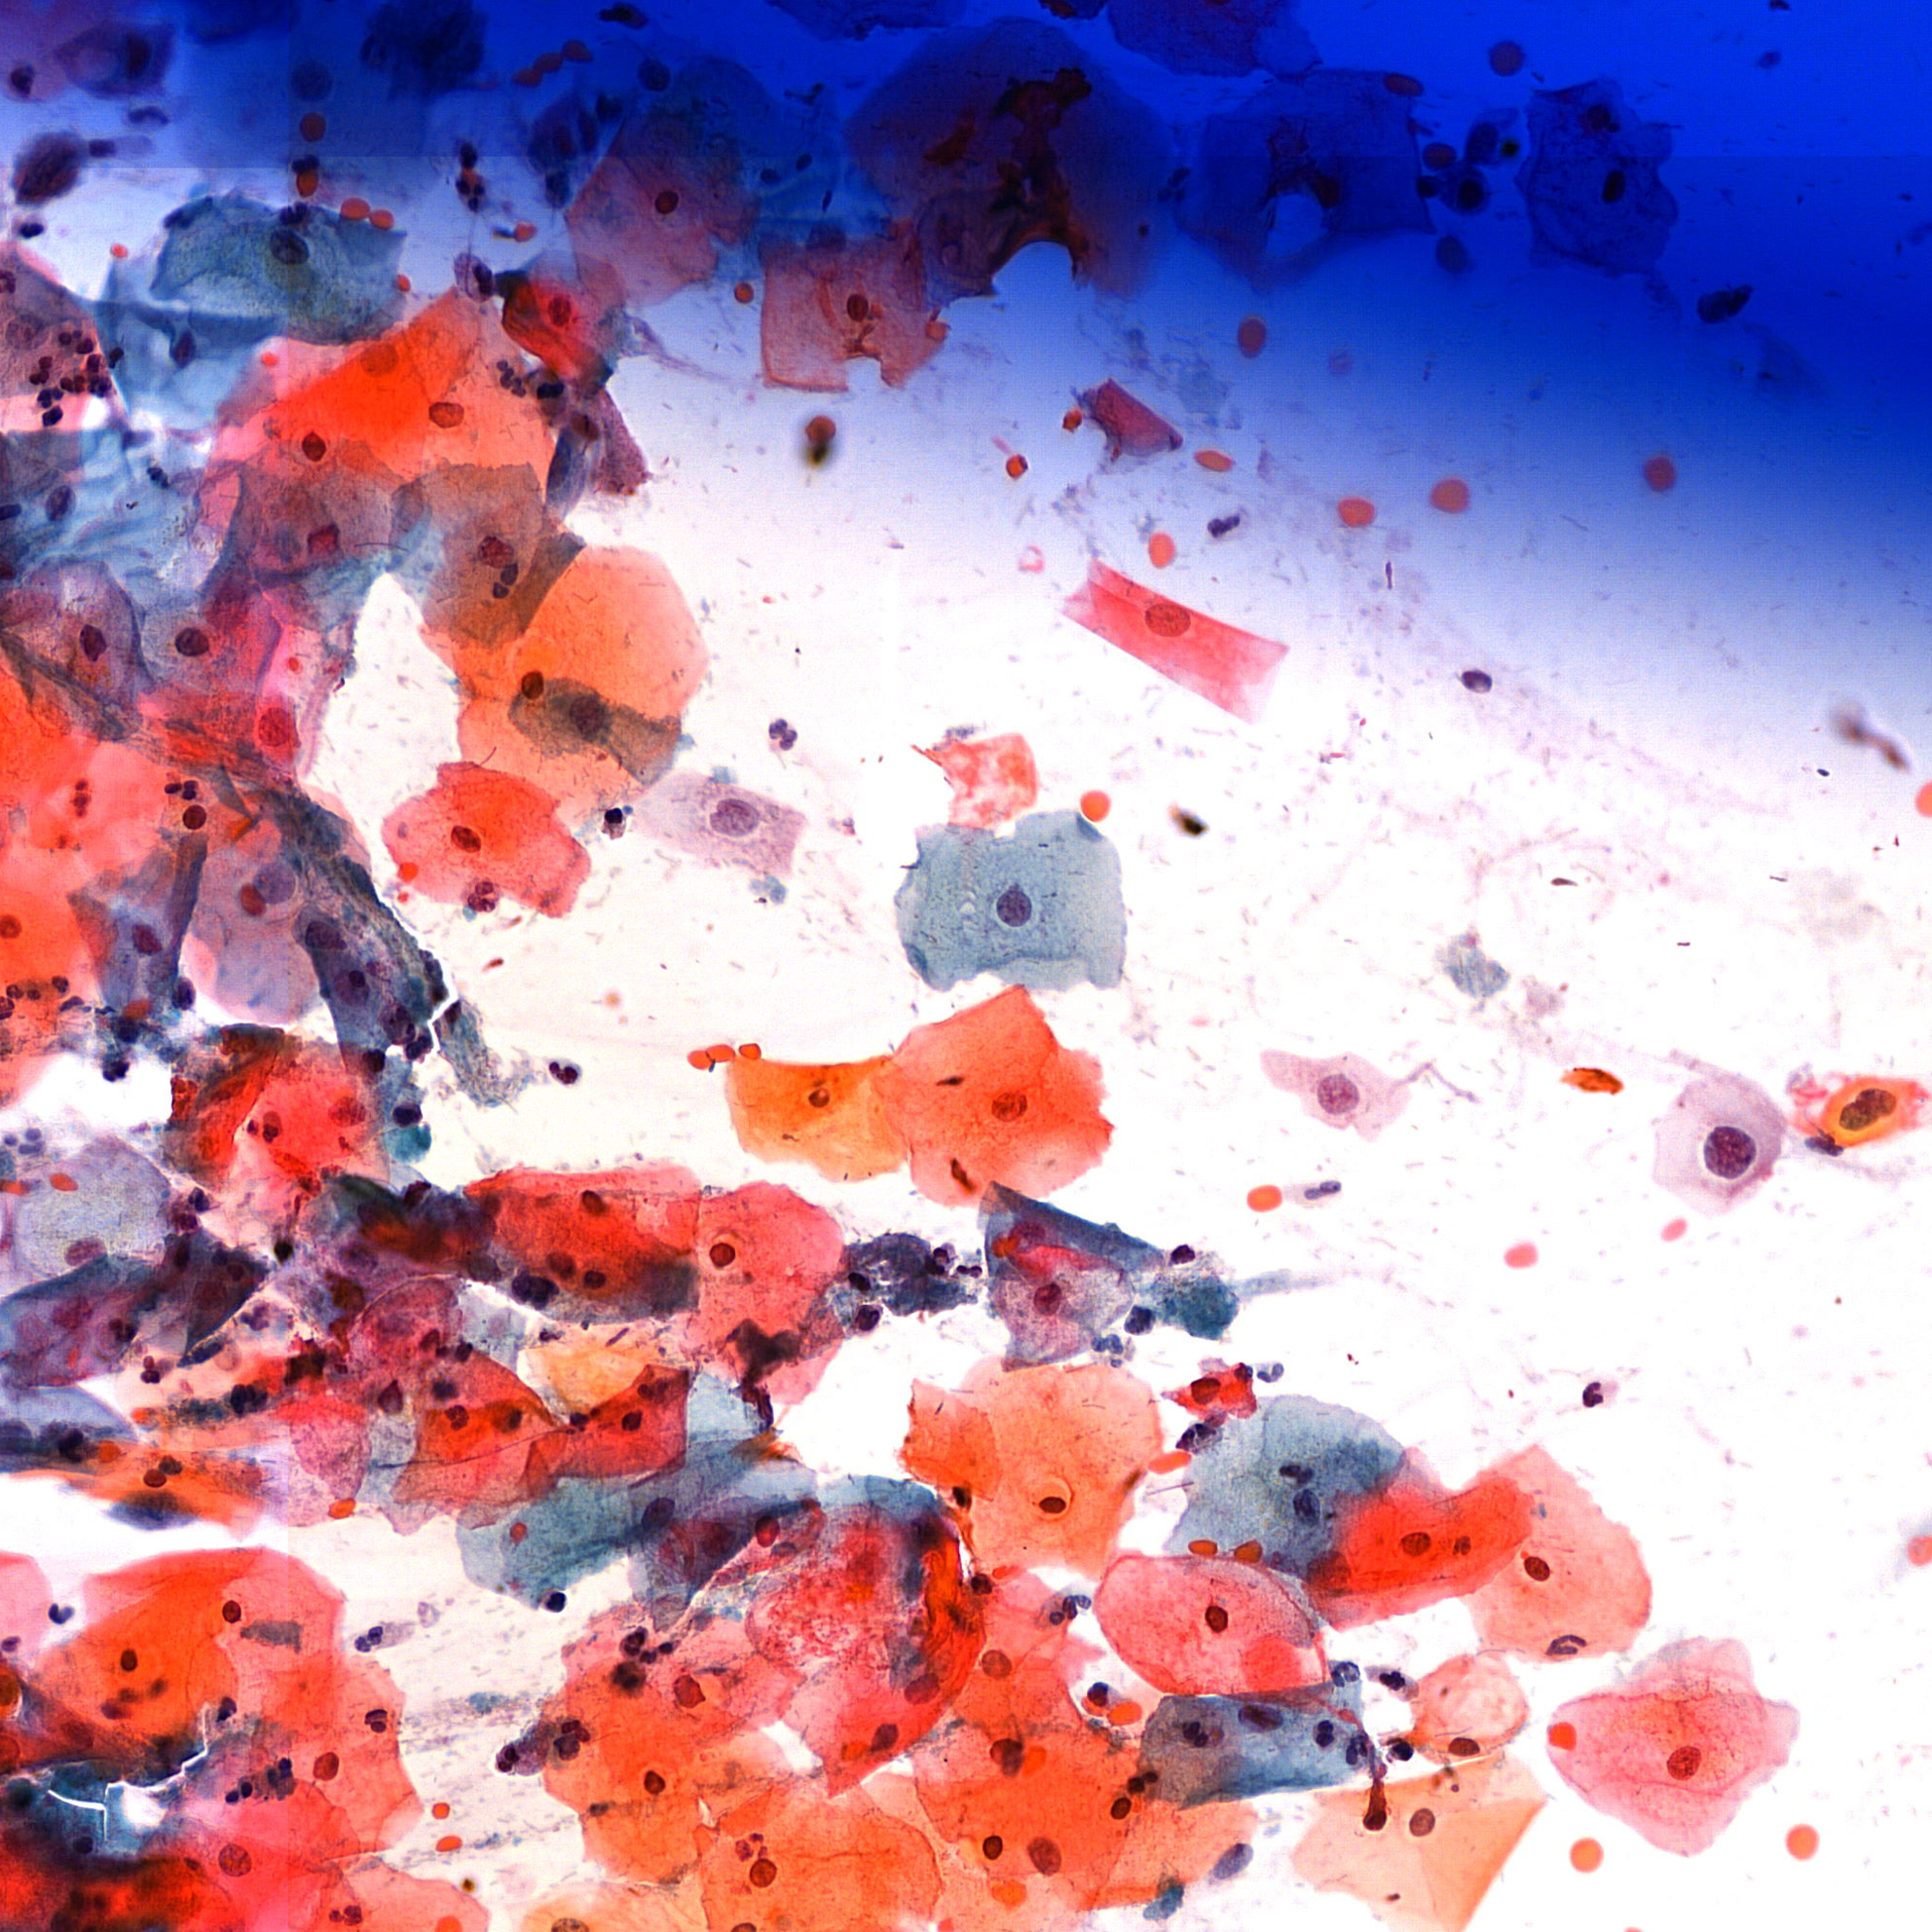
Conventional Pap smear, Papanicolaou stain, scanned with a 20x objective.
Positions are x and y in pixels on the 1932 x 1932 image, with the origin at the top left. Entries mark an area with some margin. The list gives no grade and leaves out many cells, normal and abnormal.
Normal, NILM at x=472, y=542
Normal, NILM at x=25, y=634
Normal, NILM at x=1013, y=903
Normal, NILM at x=264, y=911
Normal, NILM at x=1070, y=1270
Normal, NILM at x=1309, y=1500
Normal, NILM at x=1250, y=1747